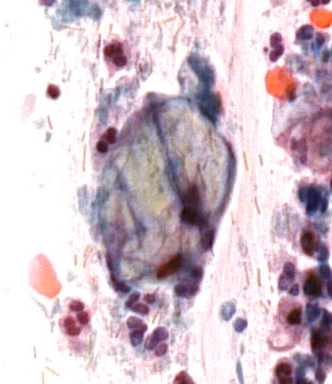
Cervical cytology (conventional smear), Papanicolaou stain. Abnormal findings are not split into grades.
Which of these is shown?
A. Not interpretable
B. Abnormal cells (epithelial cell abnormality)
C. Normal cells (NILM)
A. Not interpretable